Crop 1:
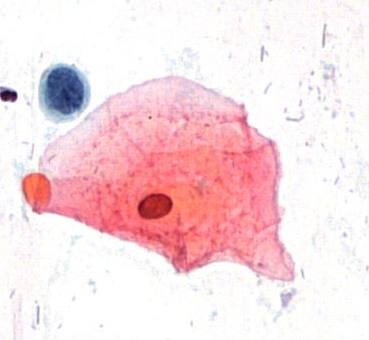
Conventional Pap smear, Papanicolaou stain, scanned with a 20x objective.
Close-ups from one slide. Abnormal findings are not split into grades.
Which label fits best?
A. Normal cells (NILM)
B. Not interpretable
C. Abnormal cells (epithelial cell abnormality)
A. Normal cells (NILM)
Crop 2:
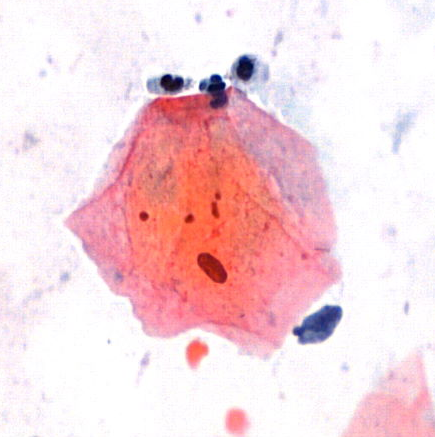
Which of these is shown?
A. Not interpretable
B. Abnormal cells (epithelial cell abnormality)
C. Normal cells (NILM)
C. Normal cells (NILM)